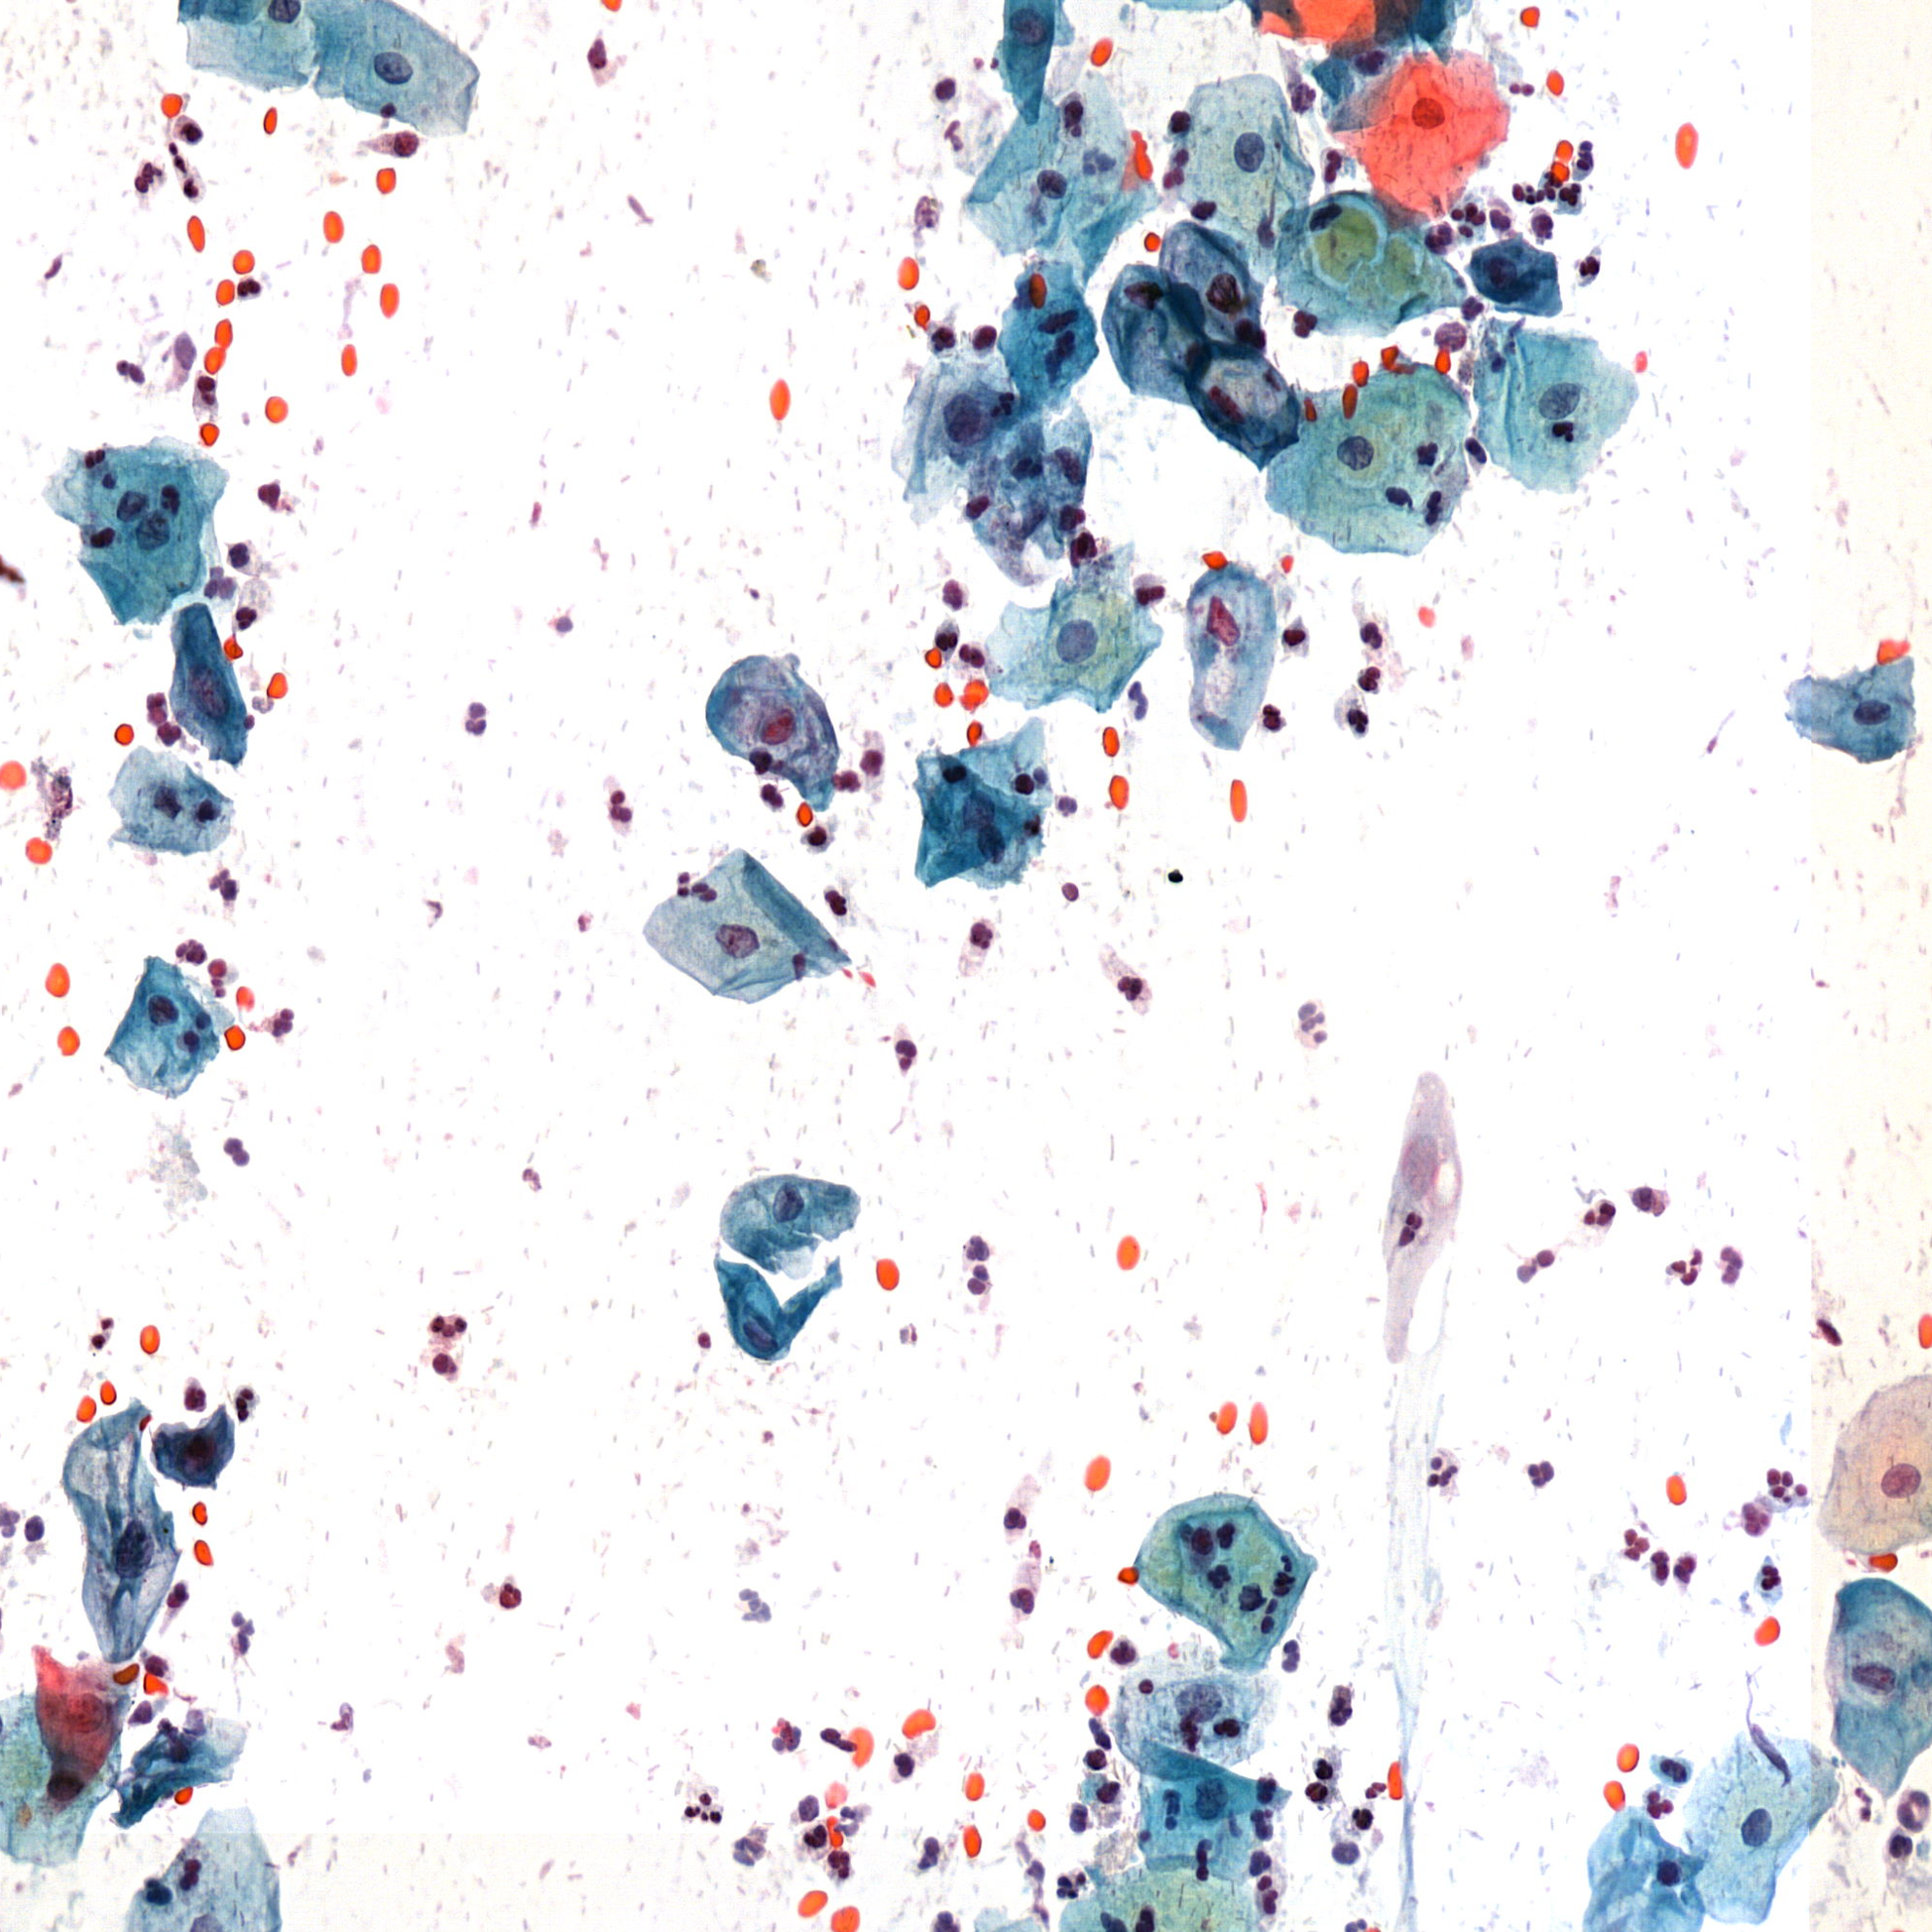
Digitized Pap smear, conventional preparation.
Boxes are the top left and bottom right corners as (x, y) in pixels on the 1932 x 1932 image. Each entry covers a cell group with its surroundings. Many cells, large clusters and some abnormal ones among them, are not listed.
- (1400, 165), (1644, 398): epithelial cell abnormality
- (0, 354), (315, 709): epithelial cell abnormality
- (895, 478), (1242, 794): epithelial cell abnormality
- (1107, 482), (1365, 822): epithelial cell abnormality
- (22, 666), (323, 941): normal, NILM
- (827, 643), (1142, 974): epithelial cell abnormality
- (559, 764), (929, 1088): epithelial cell abnormality
- (1044, 1403), (1400, 1760): normal, NILM